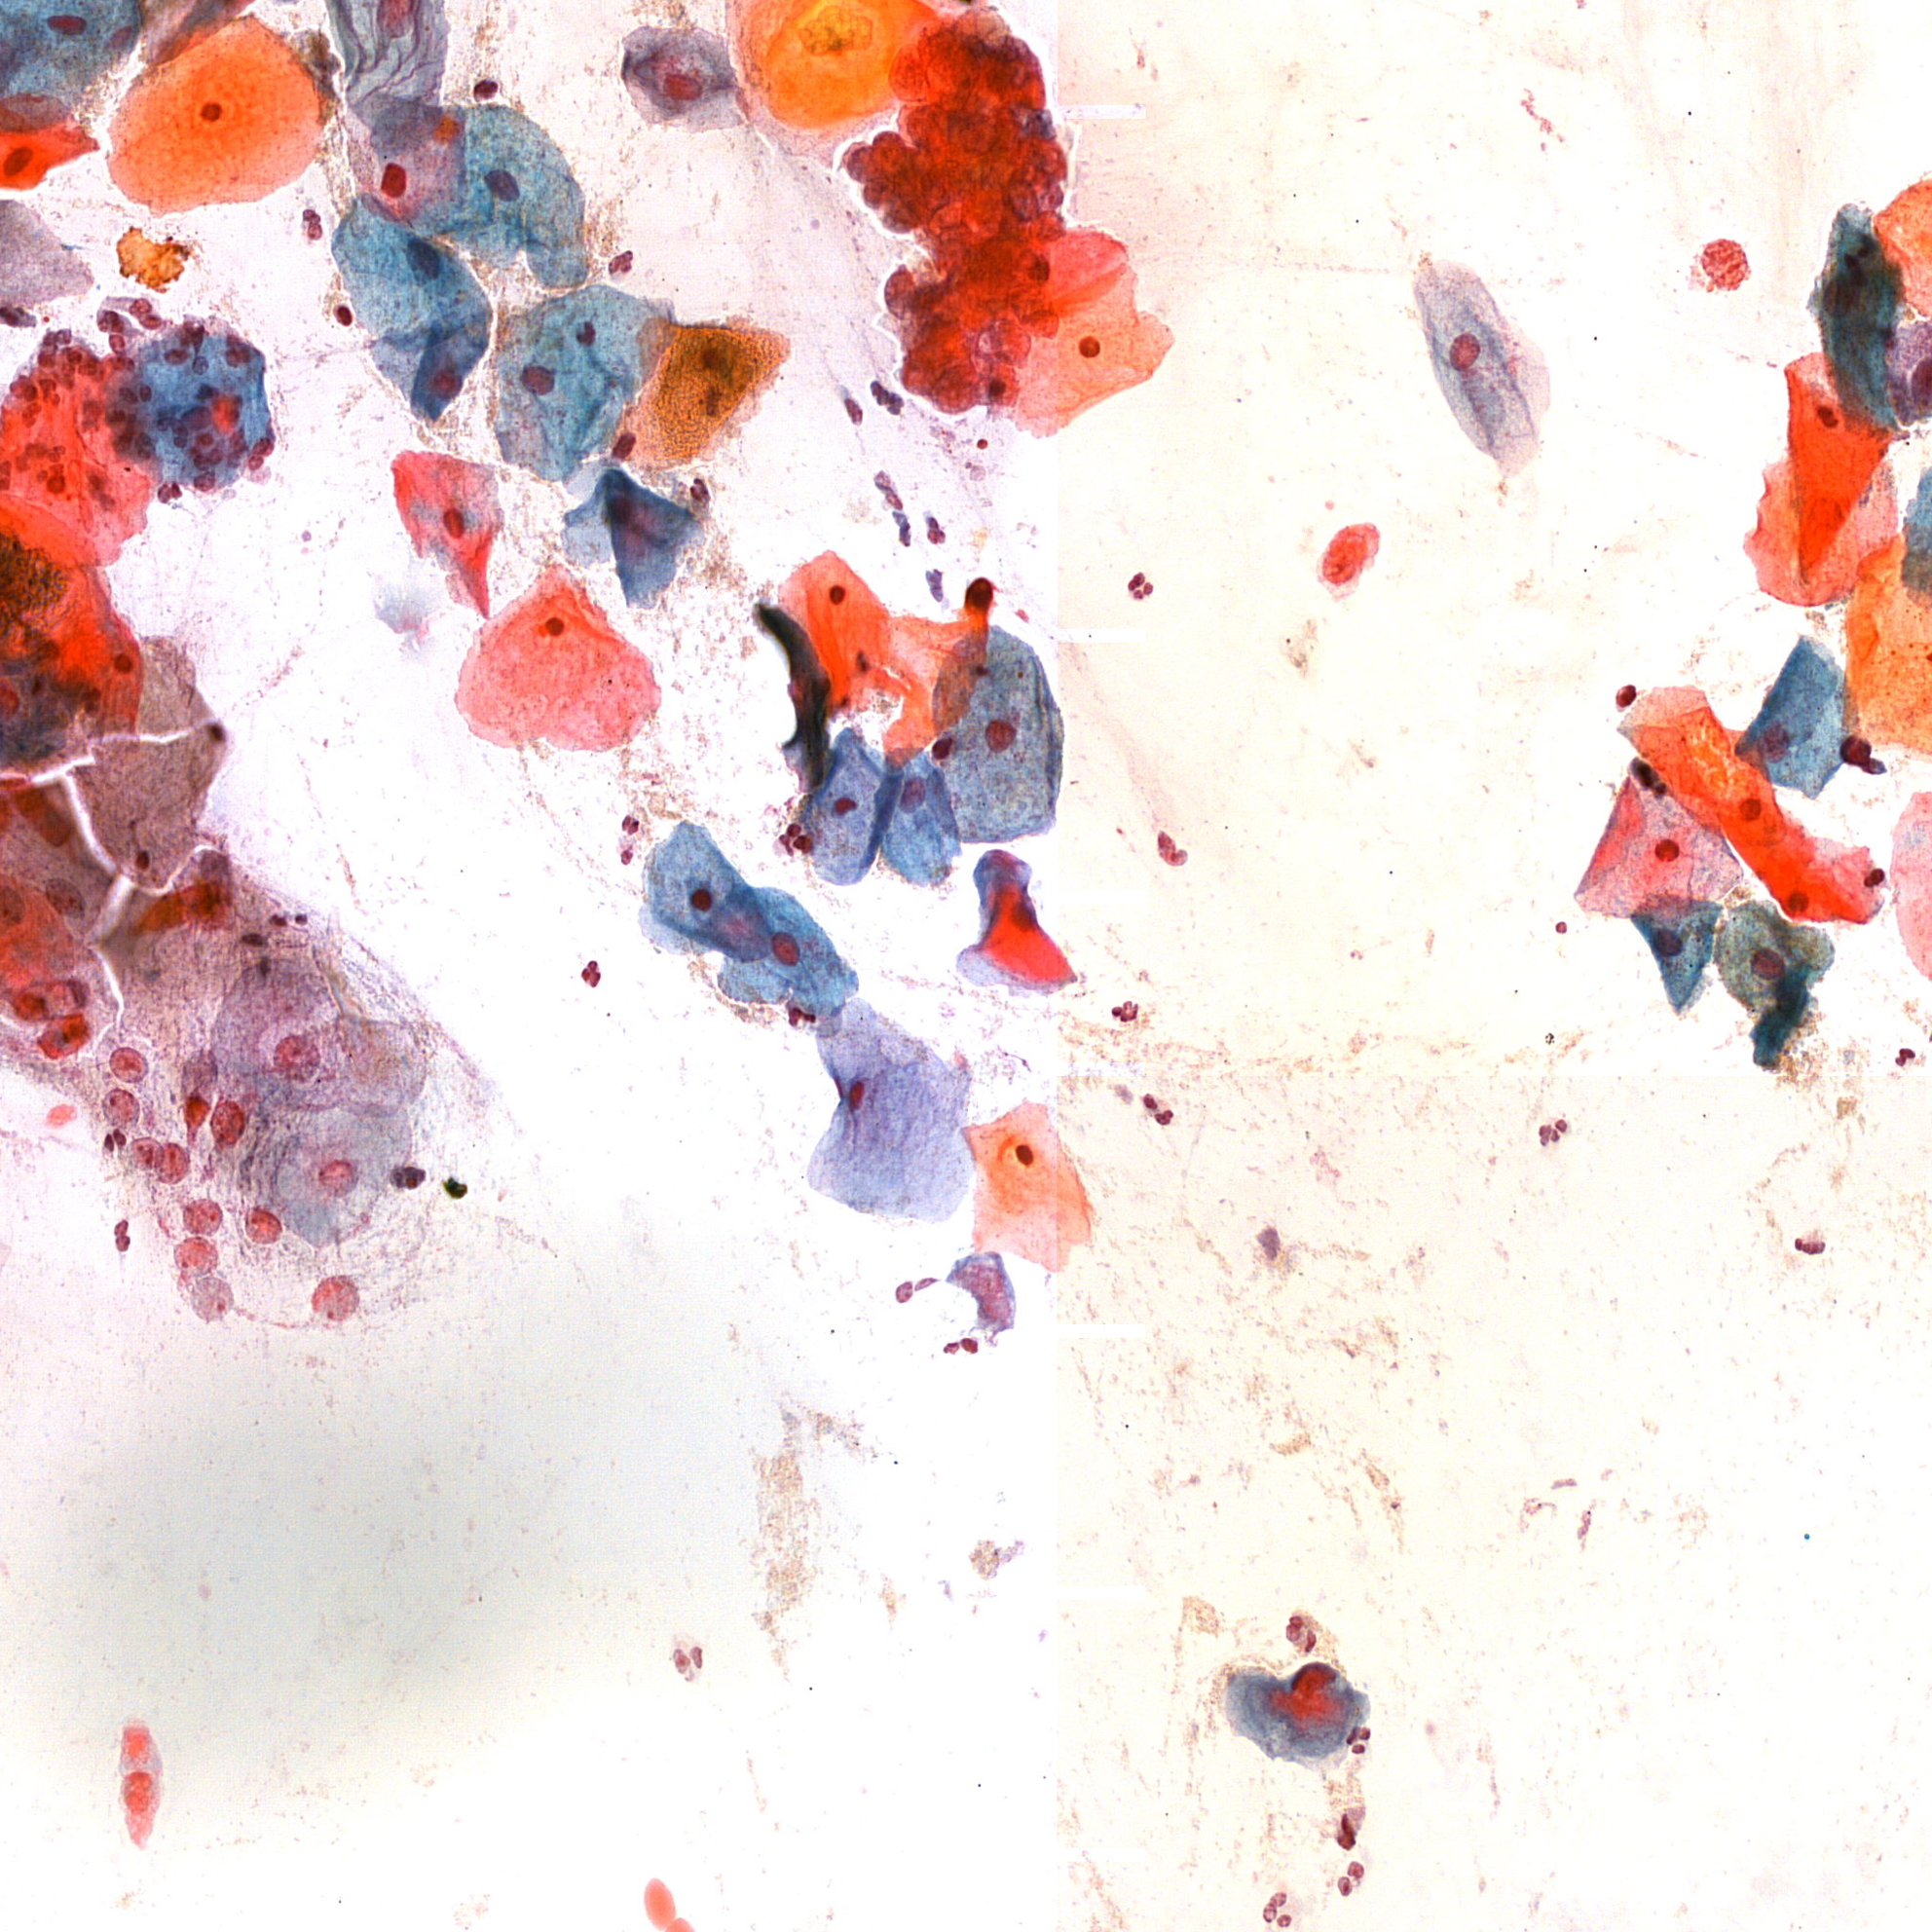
Papanicolaou-stained cervical smear.
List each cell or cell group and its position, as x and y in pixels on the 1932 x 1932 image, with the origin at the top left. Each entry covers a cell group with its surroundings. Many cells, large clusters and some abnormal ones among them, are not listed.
Abnormal epithelial cells: x=756, y=17
Negative for intraepithelial lesion or malignancy (NILM): x=225, y=137; x=1490, y=371; x=448, y=513; x=1820, y=569; x=558, y=663; x=1025, y=1188